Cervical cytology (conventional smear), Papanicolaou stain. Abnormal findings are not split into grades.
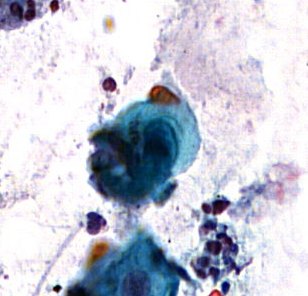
{"screening_result": "abnormal cells (epithelial cell abnormality)"}